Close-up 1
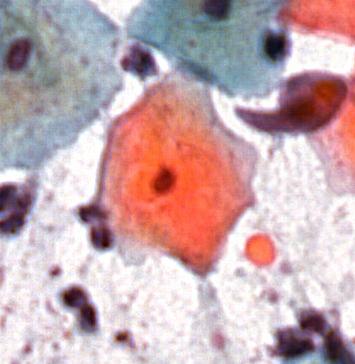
Digitized Pap smear, conventional preparation.
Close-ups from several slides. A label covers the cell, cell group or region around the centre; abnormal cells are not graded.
Classified as normal, NILM.
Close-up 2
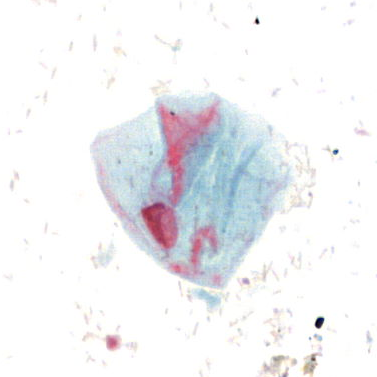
Classified as normal, NILM.
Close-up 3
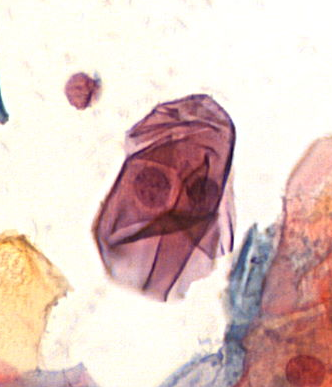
Read as abnormal cells (epithelial cell abnormality).
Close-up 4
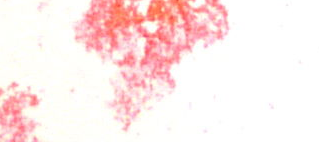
Seen here: unsuitable for assessment.